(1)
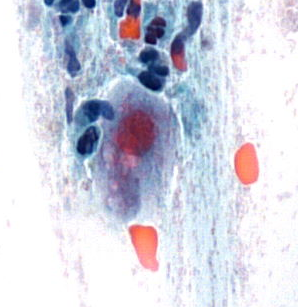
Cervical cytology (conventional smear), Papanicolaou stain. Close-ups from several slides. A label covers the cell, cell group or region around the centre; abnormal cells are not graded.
Seen here: normal, NILM.
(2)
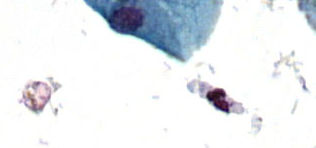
Seen here: unsuitable for assessment.
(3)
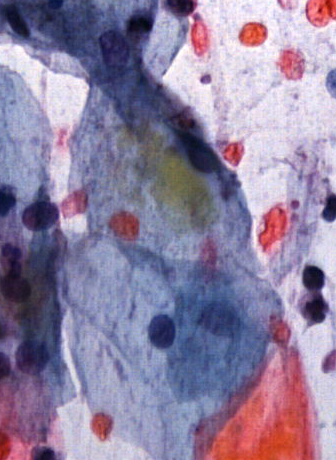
Seen here: normal, NILM.
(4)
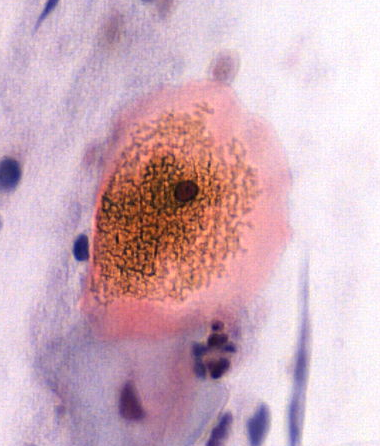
Interpretation: normal, NILM.
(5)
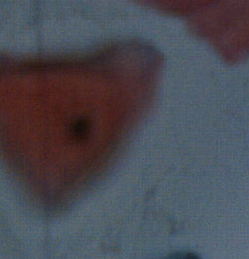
Interpretation: unsuitable for assessment.
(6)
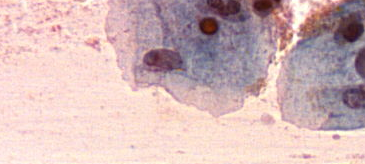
Interpretation: normal, NILM.